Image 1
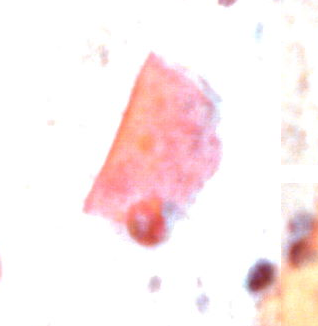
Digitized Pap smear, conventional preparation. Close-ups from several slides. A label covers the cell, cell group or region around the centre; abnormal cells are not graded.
Classified as not suitable for evaluation.
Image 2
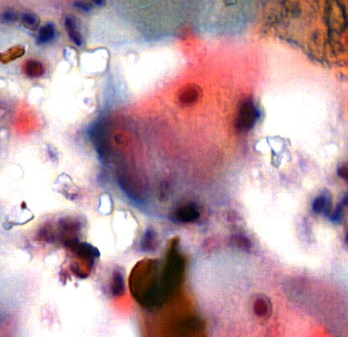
Interpretation: not suitable for evaluation.
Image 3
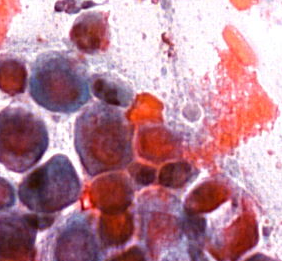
Seen here: normal, NILM.
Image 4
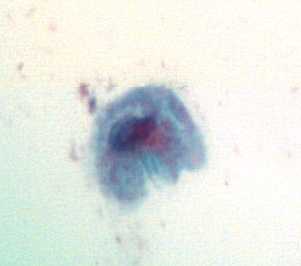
Normal, NILM.
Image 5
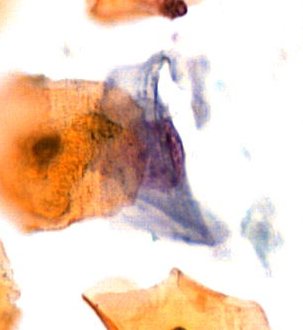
Classified as normal, NILM.